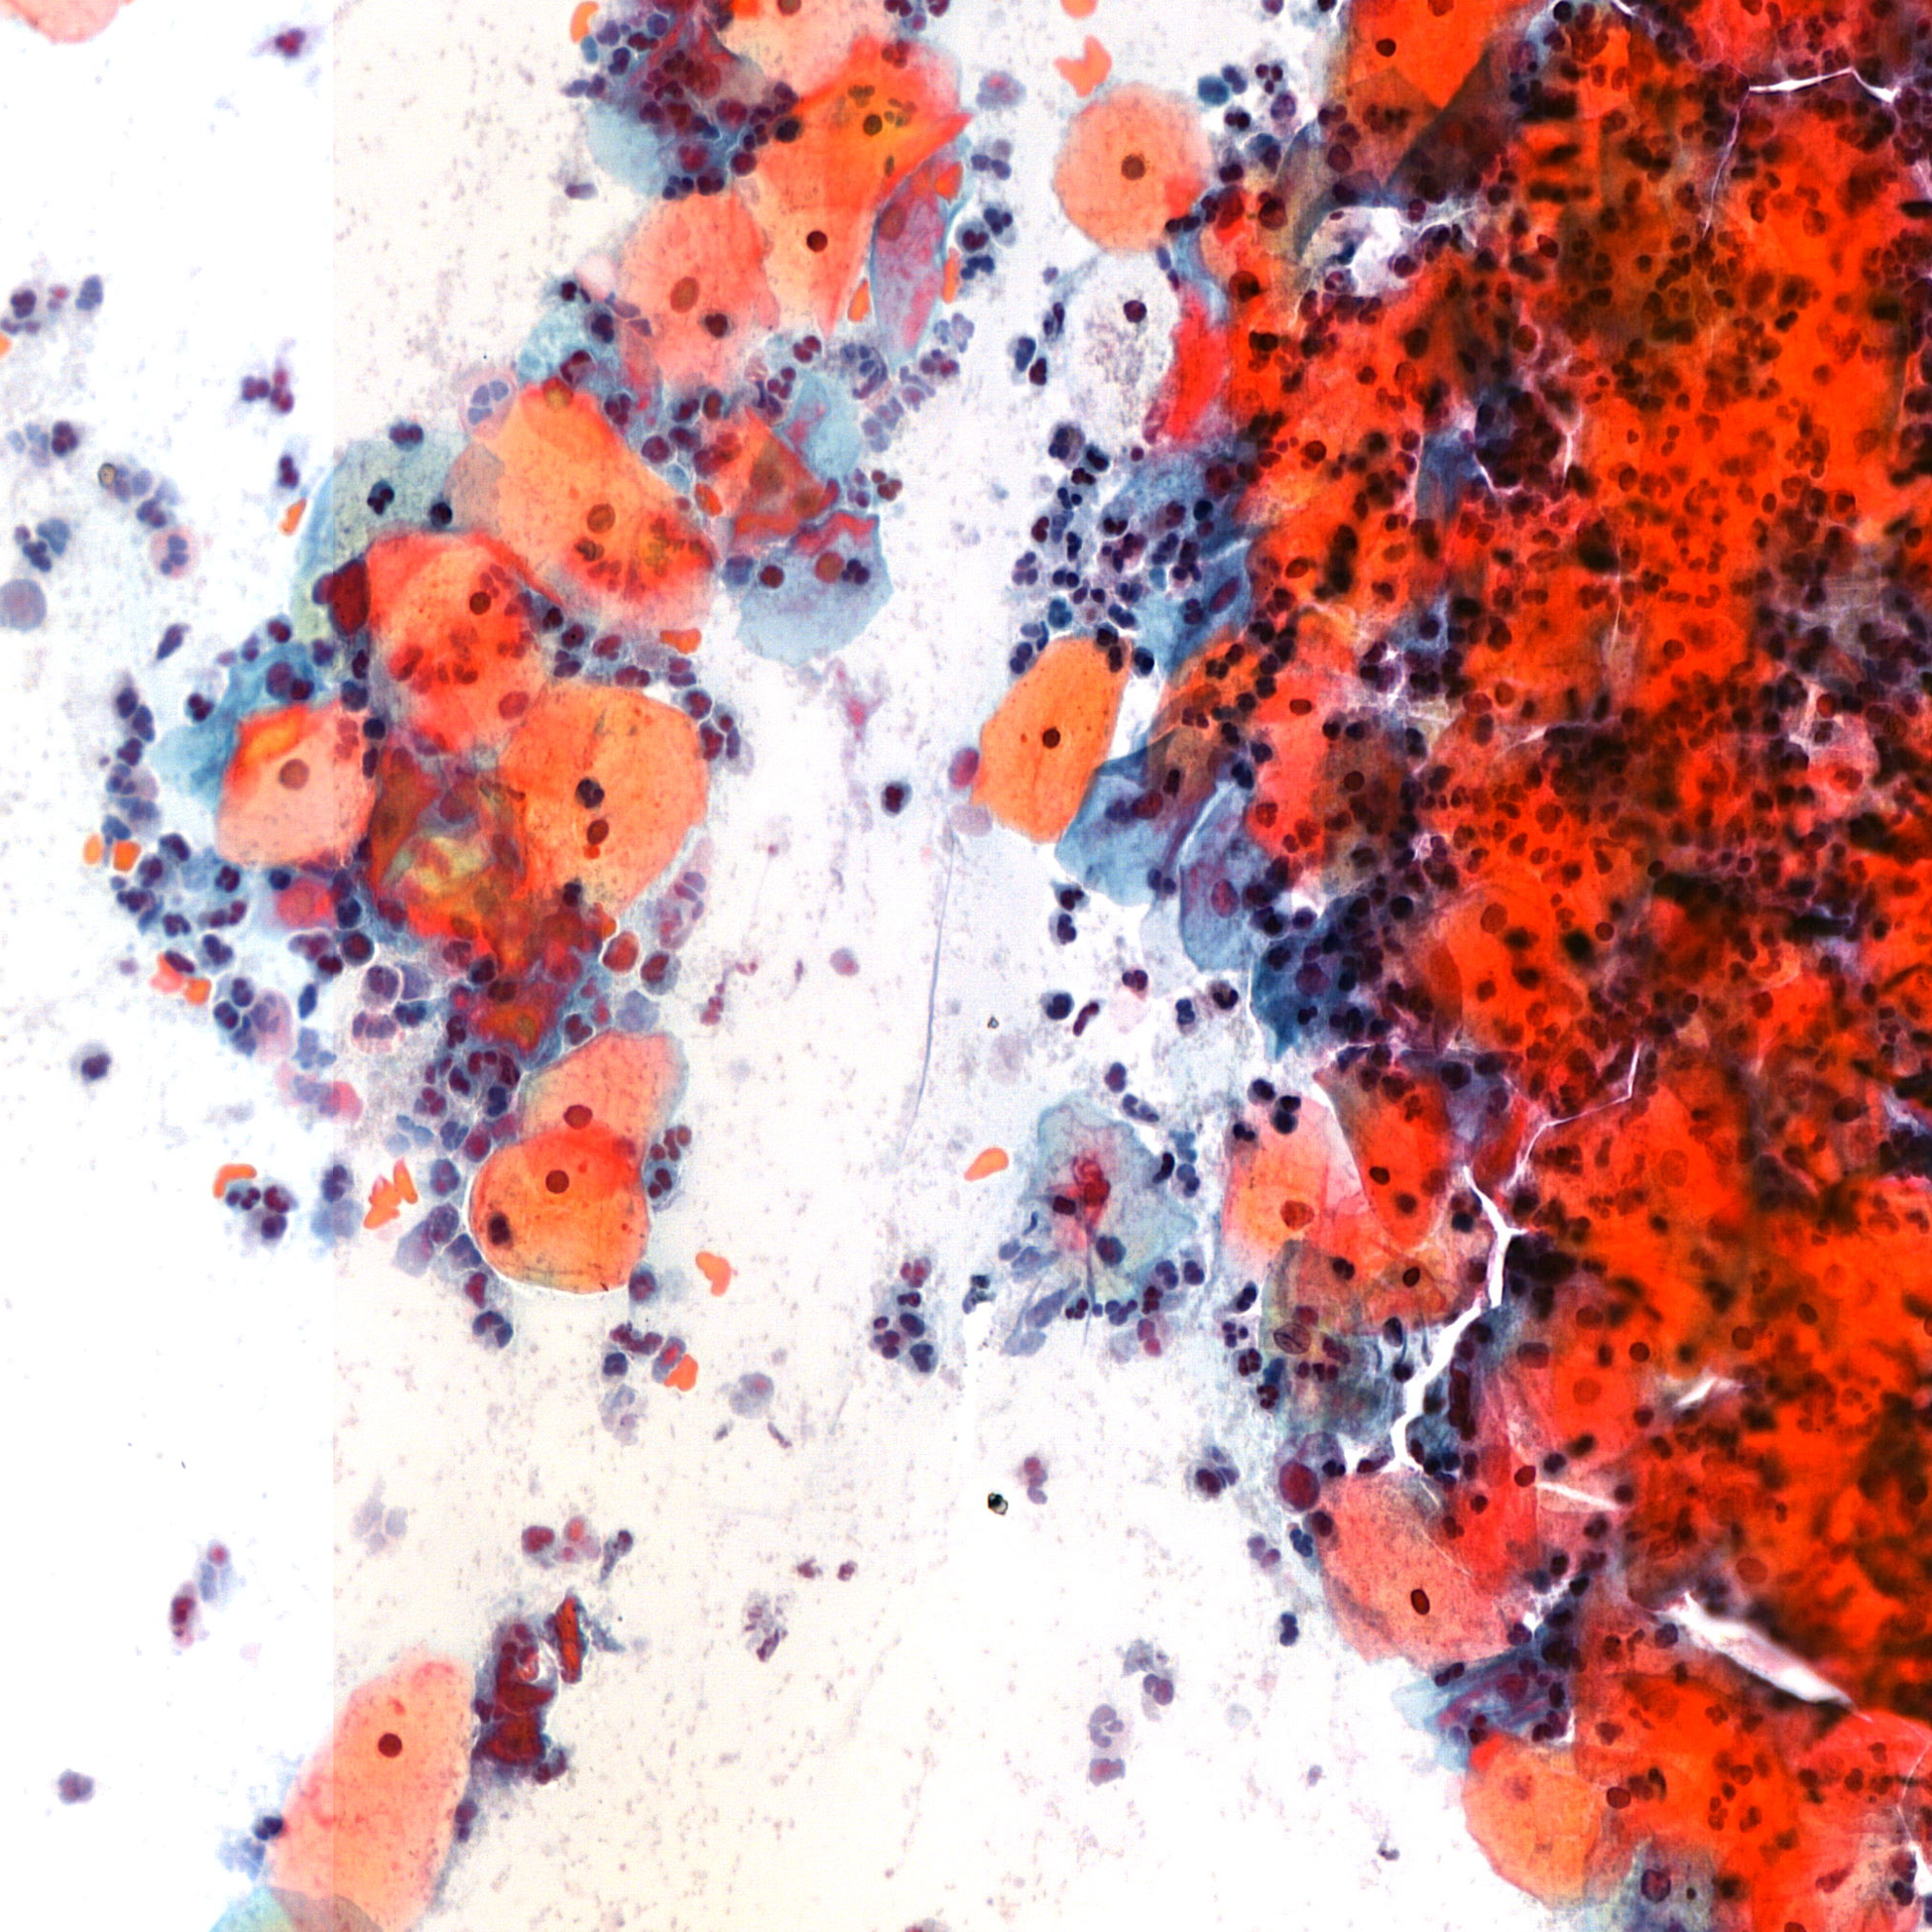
Conventional Pap smear, Papanicolaou stain, scanned with a 20x objective.
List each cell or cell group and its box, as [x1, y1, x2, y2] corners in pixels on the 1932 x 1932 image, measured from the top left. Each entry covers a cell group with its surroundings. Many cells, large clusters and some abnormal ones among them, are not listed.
- [633, 338, 980, 749]: negative for intraepithelial lesion or malignancy (NILM)
- [1683, 426, 1932, 752]: unsuitable for assessment